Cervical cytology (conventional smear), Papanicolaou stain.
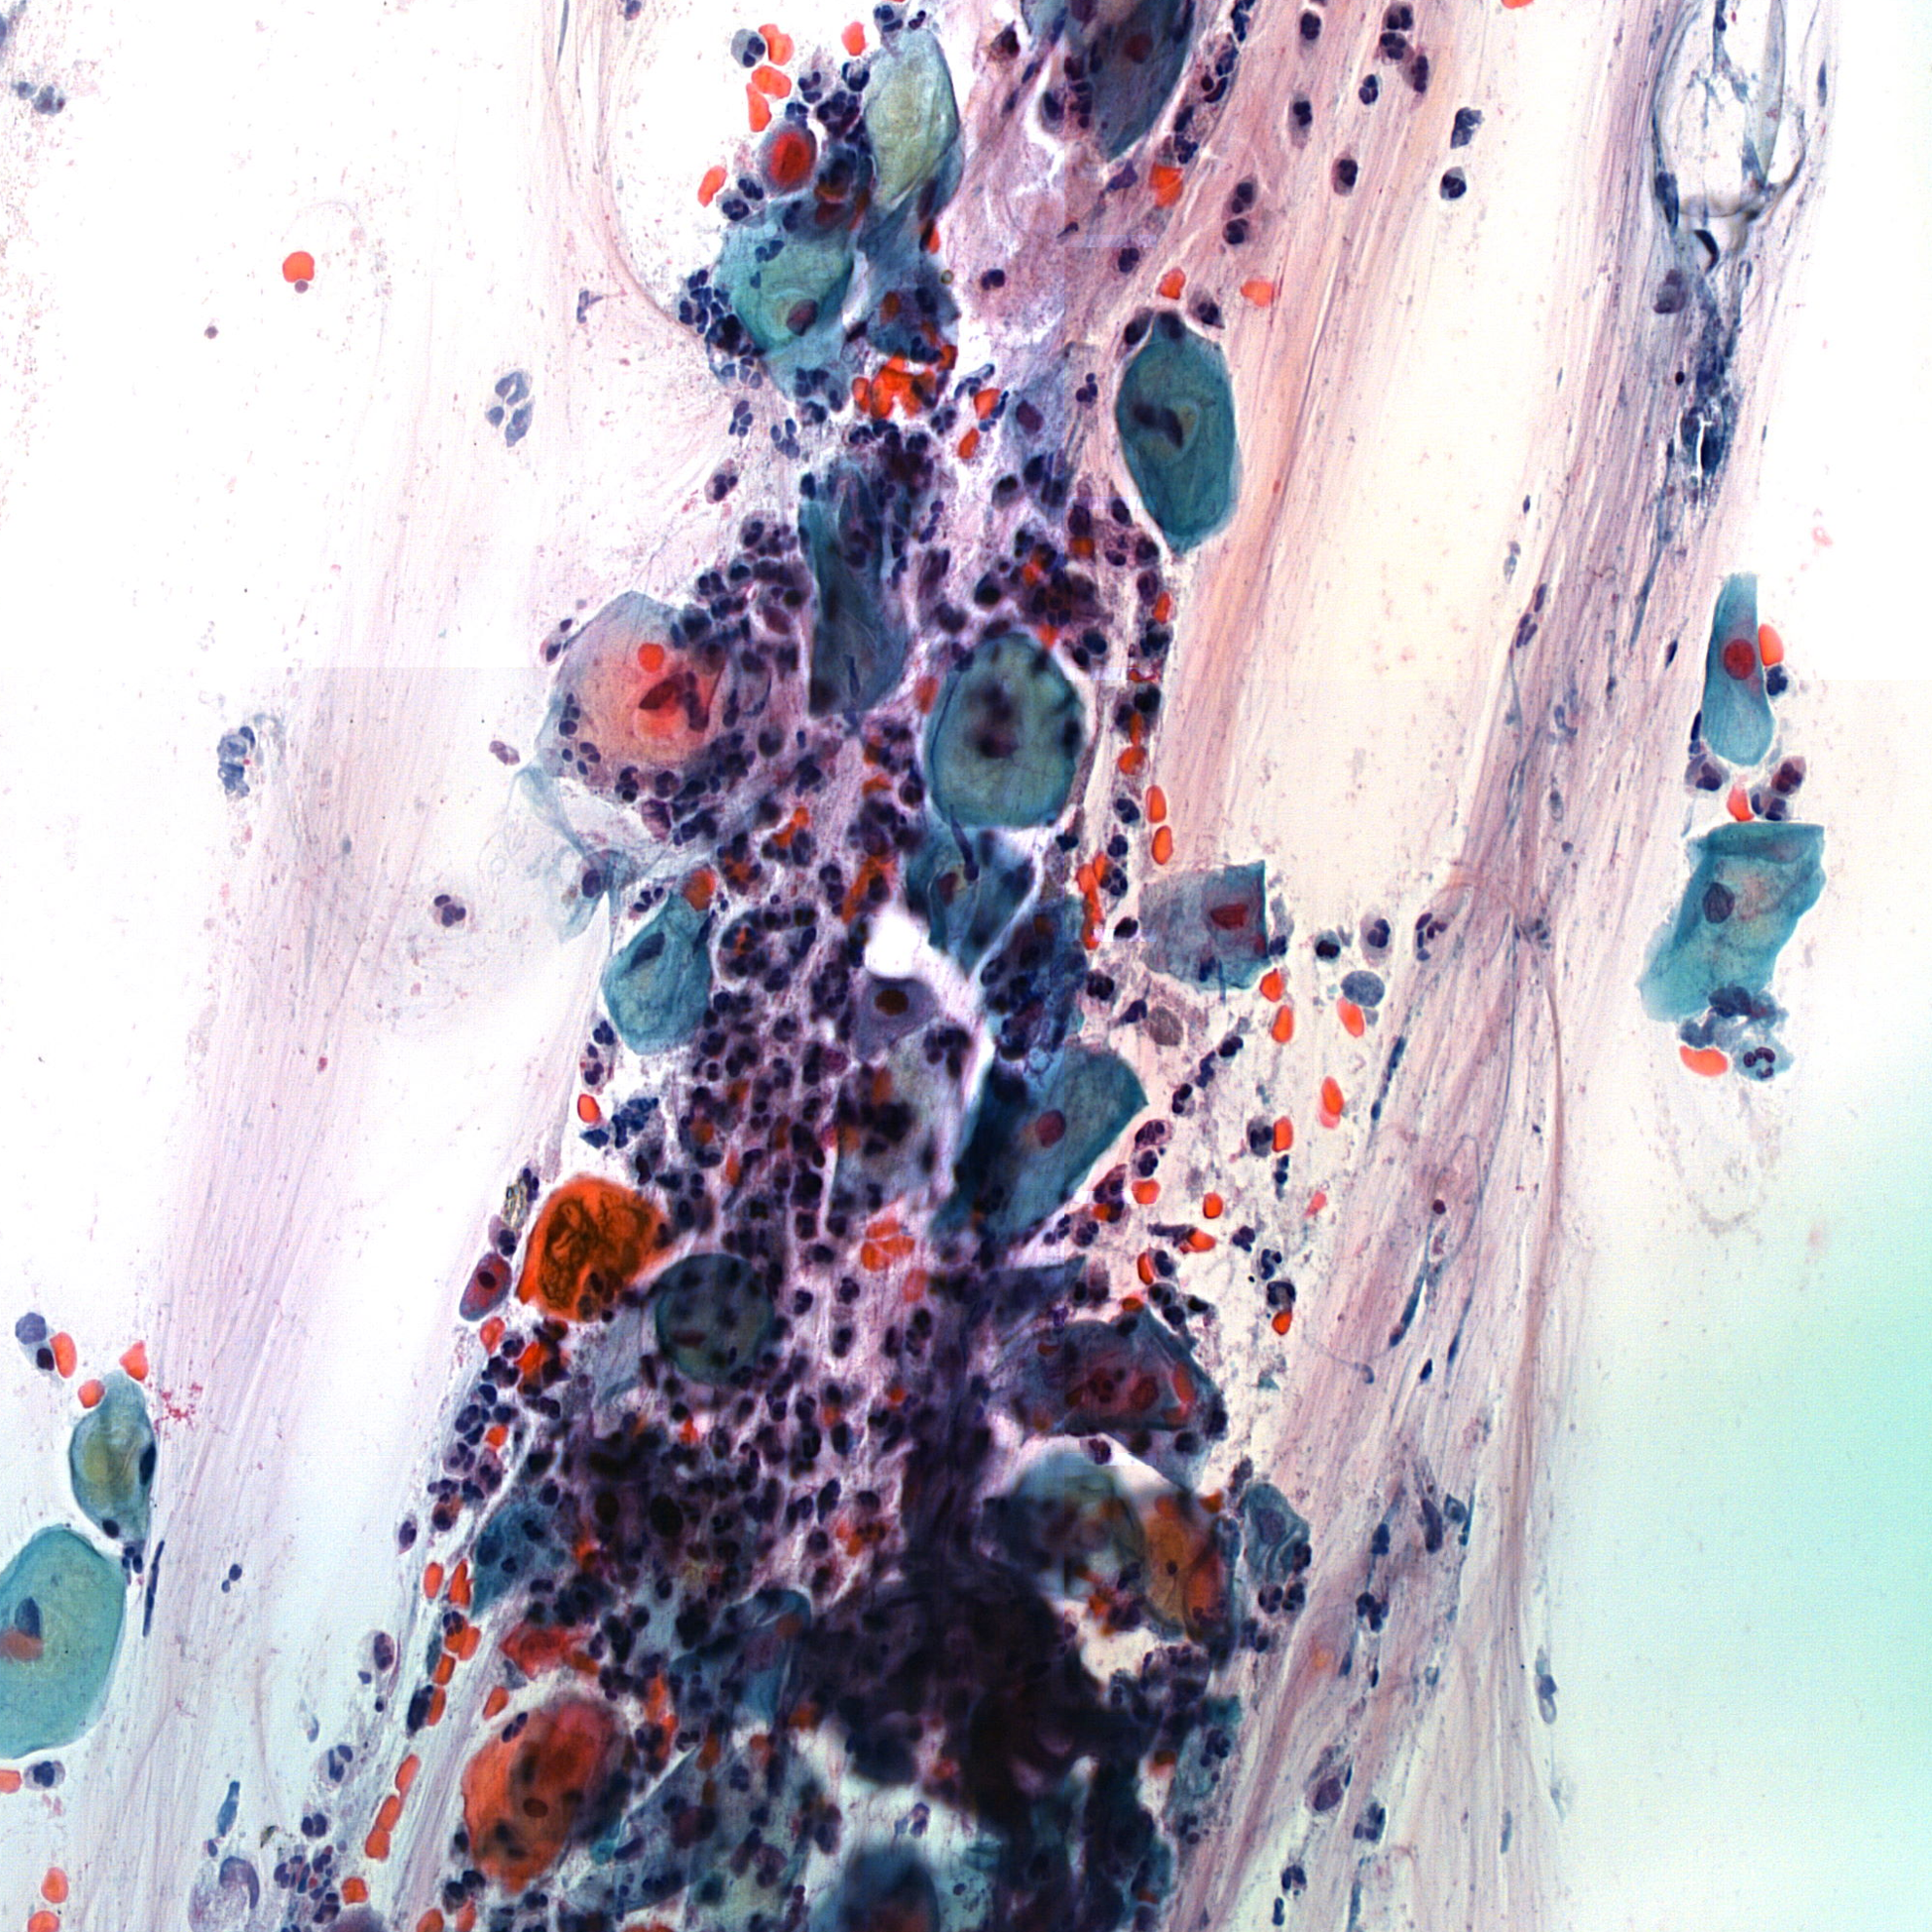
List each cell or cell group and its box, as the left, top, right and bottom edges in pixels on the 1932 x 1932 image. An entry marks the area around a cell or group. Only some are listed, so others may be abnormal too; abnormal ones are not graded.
Normal, NILM at left=926, top=0, right=1277, bottom=209
Abnormal cells (epithelial cell abnormality) at left=1550, top=730, right=1915, bottom=1136
Normal, NILM at left=365, top=1621, right=712, bottom=1932